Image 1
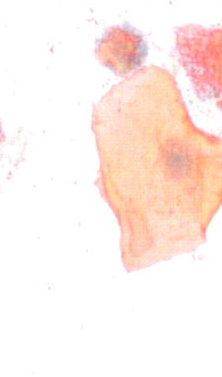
Conventional Pap smear, Papanicolaou stain, scanned with a 20x objective.
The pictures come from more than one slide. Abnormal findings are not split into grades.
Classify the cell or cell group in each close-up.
Unsuitable for assessment.
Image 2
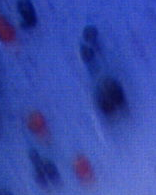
Classified as unsuitable for assessment.
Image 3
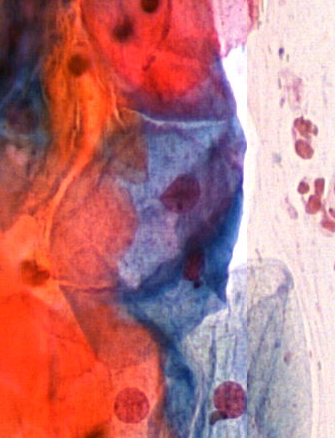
Interpretation: no epithelial abnormality (NILM).
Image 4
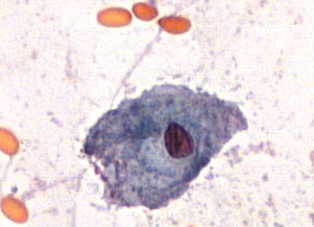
Classified as no epithelial abnormality (NILM).
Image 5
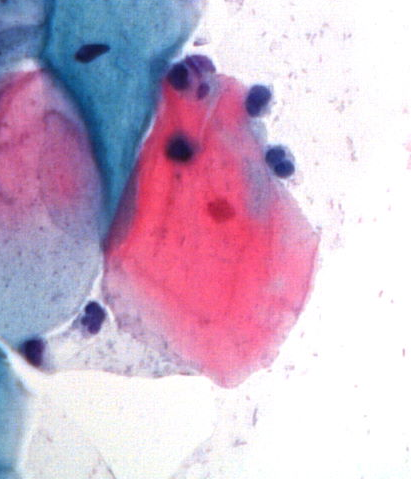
Seen here: no epithelial abnormality (NILM).
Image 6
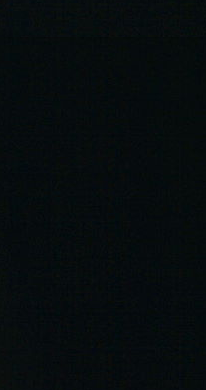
Classified as unsuitable for assessment.
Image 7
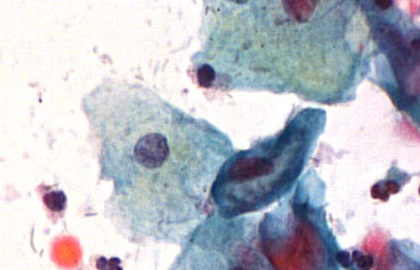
Classified as no epithelial abnormality (NILM).
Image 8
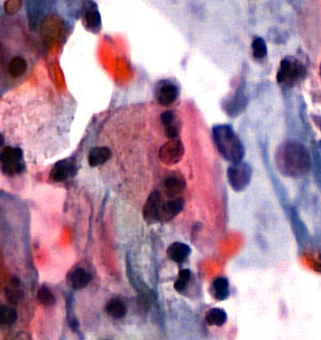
No epithelial abnormality (NILM).